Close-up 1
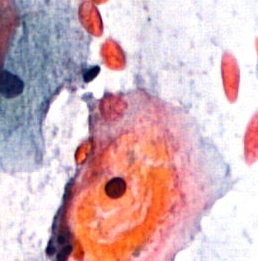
Digitized Pap smear, conventional preparation.
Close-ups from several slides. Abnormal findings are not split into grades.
{"screening_result": "normal cells (NILM)"}
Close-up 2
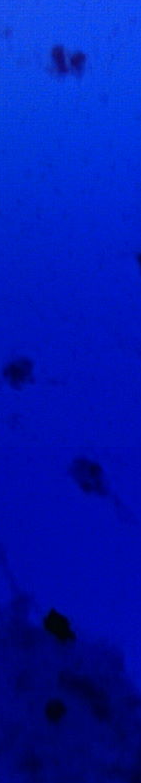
{"screening_result": "not interpretable"}
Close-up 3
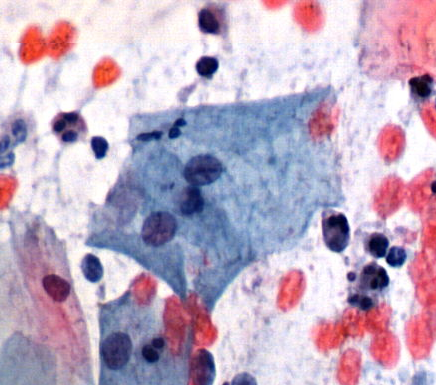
{"screening_result": "normal cells (NILM)"}
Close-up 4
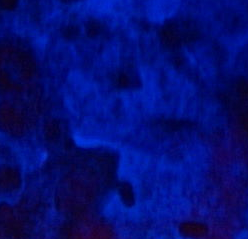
{"screening_result": "not interpretable"}
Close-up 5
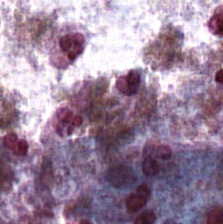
{"screening_result": "not interpretable"}